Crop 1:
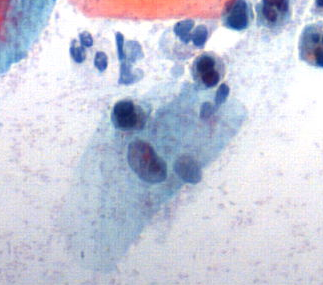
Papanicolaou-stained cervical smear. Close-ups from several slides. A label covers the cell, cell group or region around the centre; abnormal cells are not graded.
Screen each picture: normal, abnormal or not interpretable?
Classified as normal cells (NILM).
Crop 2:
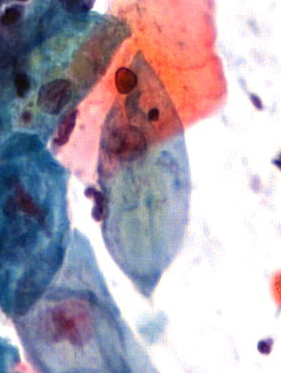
Seen here: normal cells (NILM).
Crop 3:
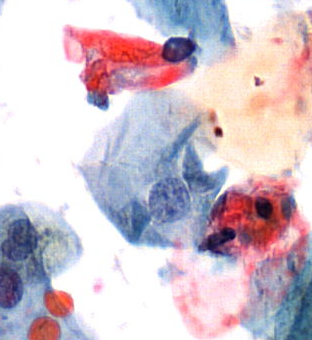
Classified as epithelial cell abnormality.